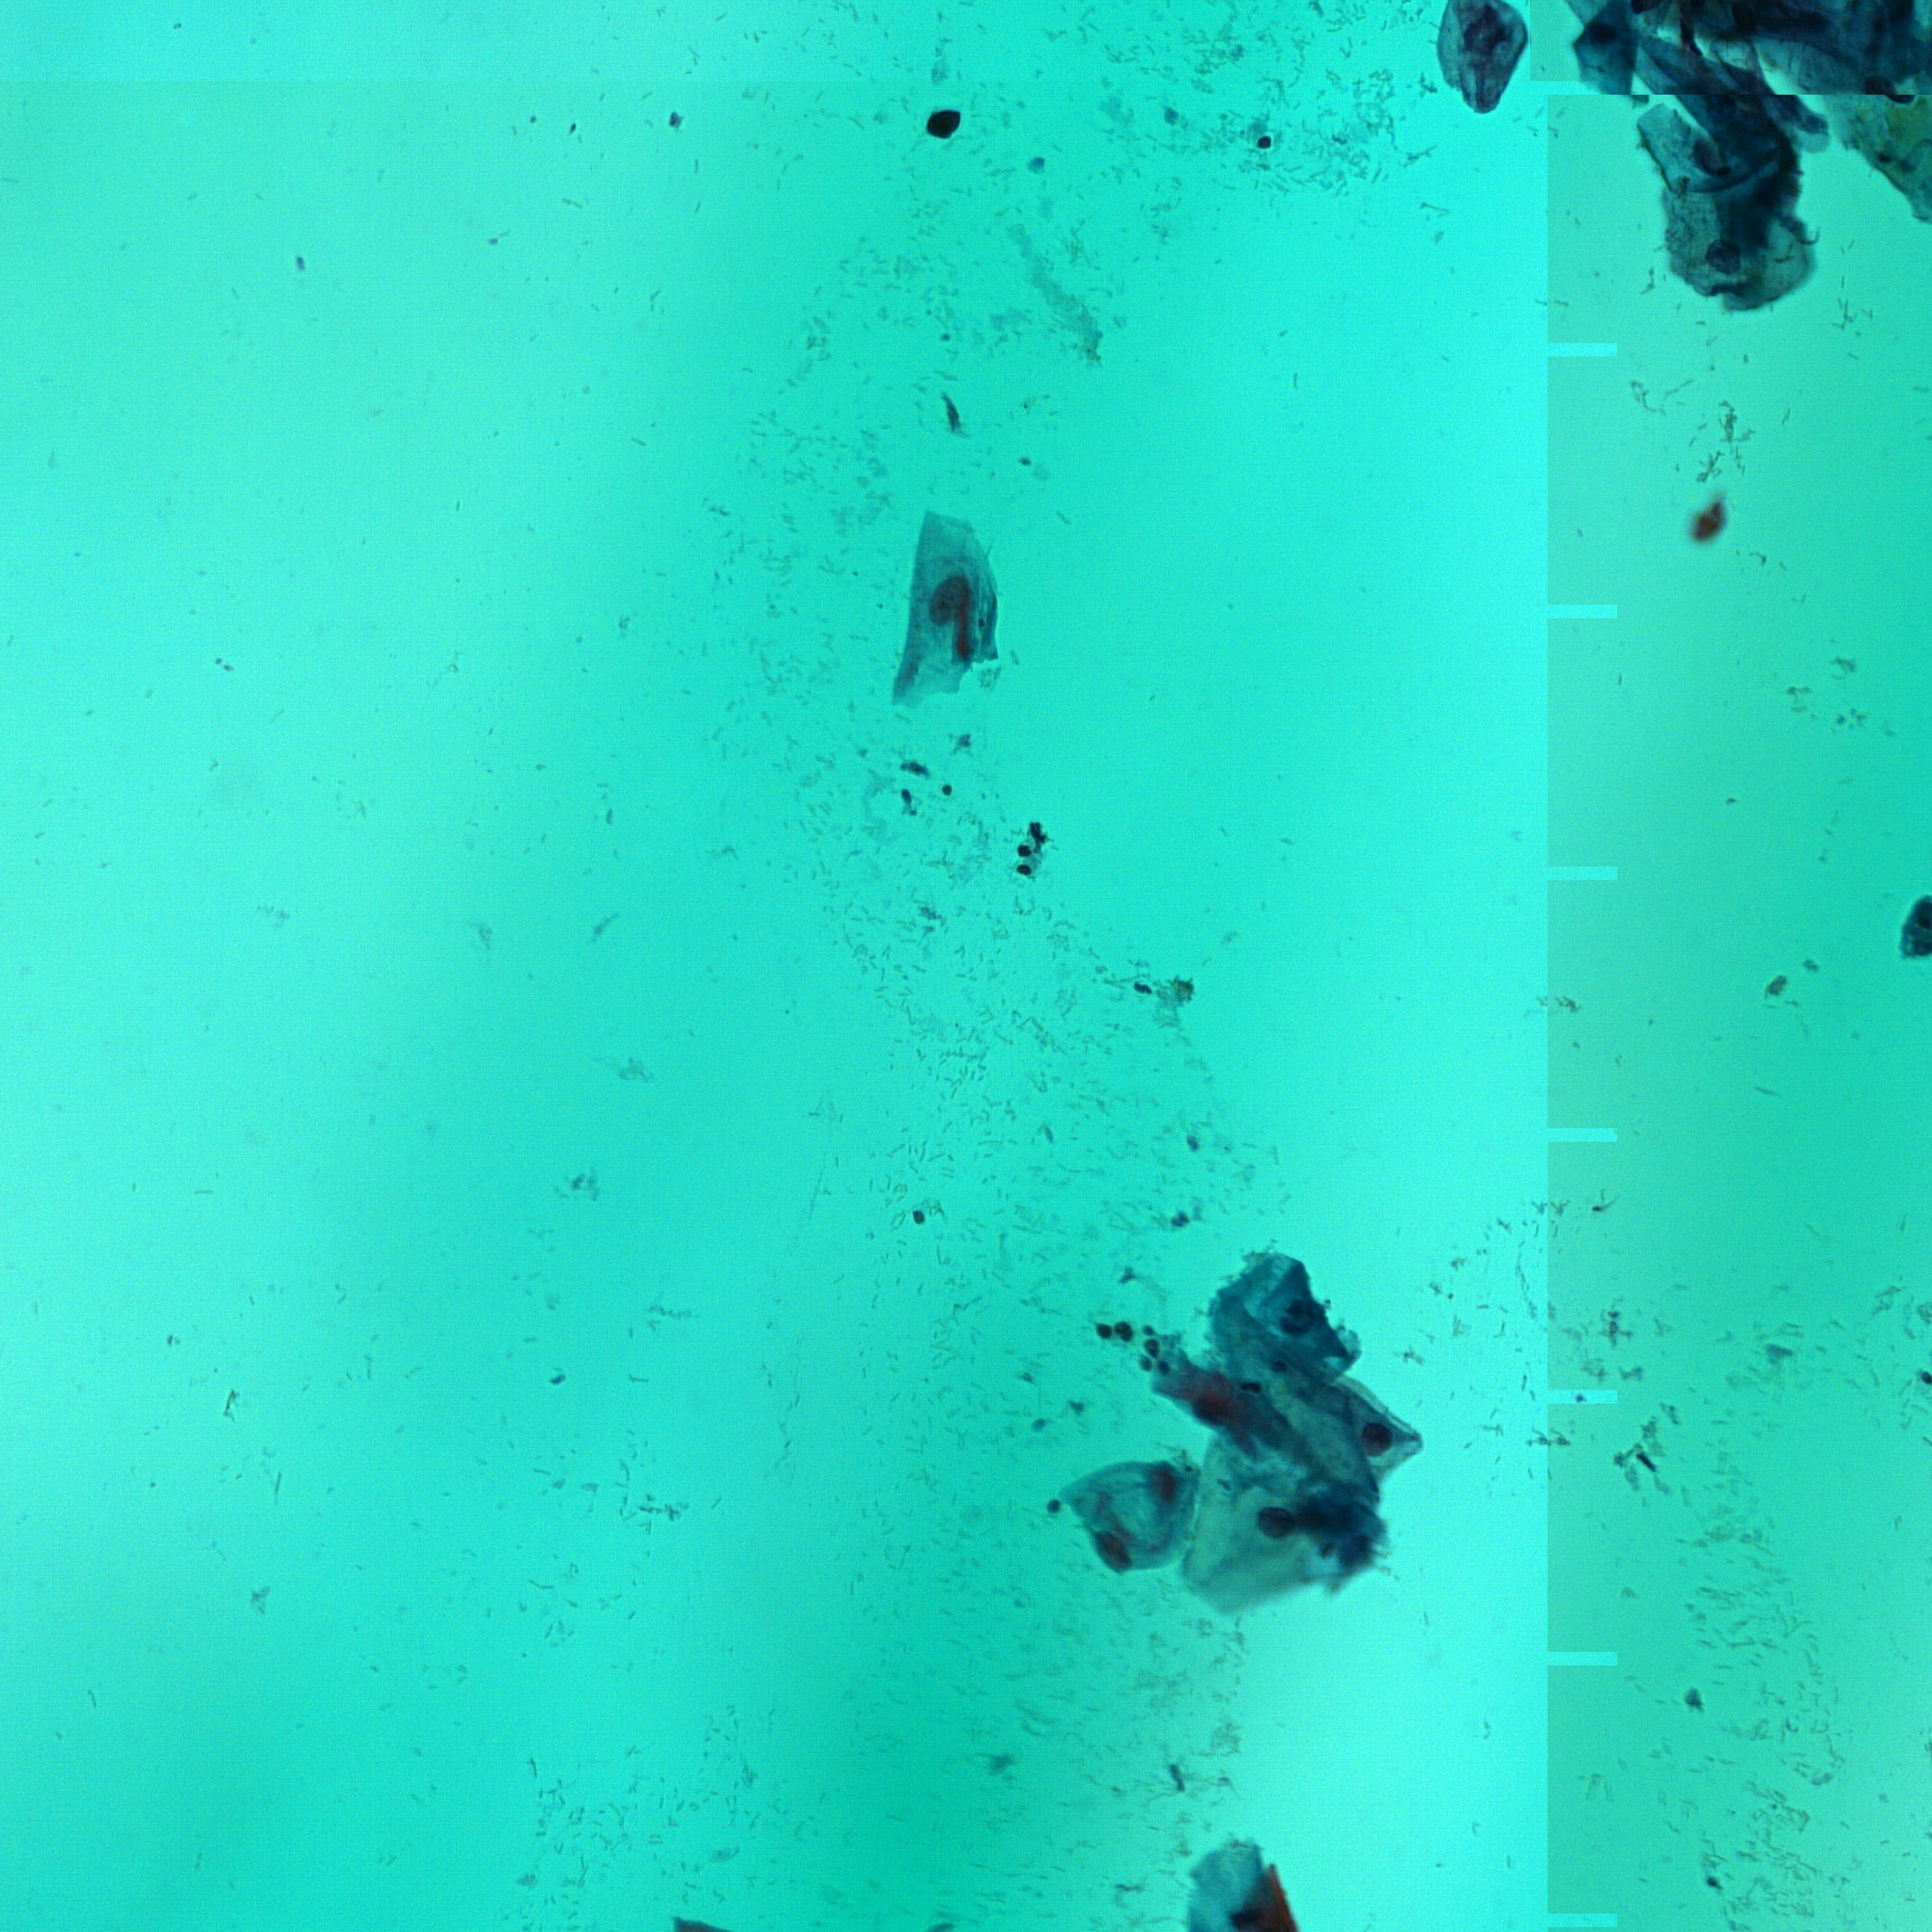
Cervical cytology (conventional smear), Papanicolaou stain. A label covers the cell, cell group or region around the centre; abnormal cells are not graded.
{"screening_result": "not interpretable"}